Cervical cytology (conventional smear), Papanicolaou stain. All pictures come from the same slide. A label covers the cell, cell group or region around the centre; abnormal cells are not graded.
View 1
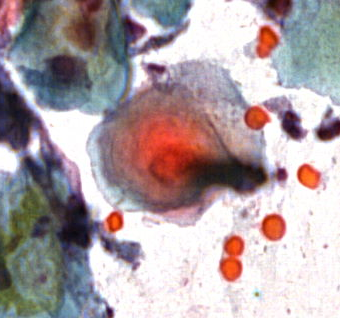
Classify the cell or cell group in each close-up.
Seen here: negative for intraepithelial lesion or malignancy (NILM).
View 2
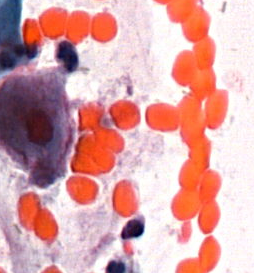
Classified as negative for intraepithelial lesion or malignancy (NILM).
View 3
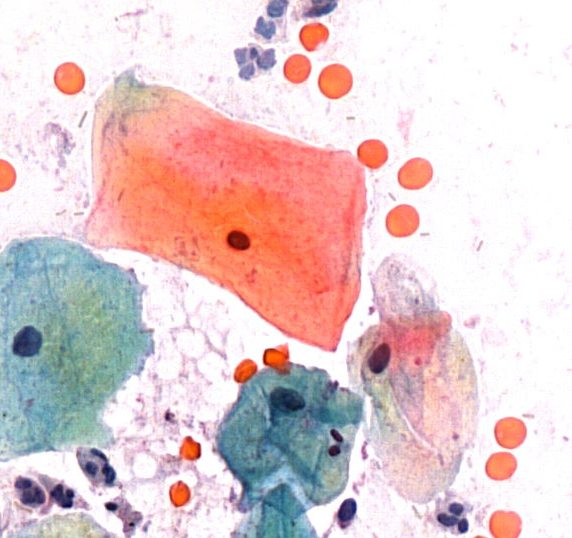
Classified as negative for intraepithelial lesion or malignancy (NILM).
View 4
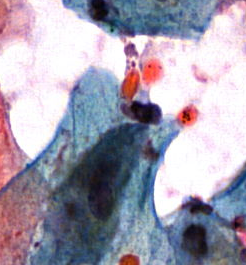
Interpretation: negative for intraepithelial lesion or malignancy (NILM).
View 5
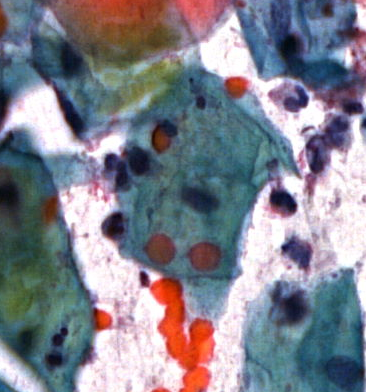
Classified as negative for intraepithelial lesion or malignancy (NILM).
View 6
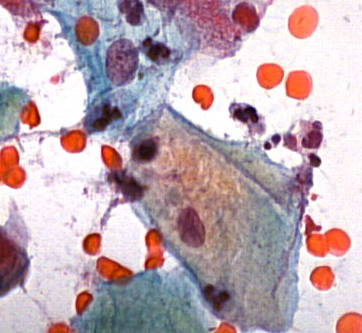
Classified as negative for intraepithelial lesion or malignancy (NILM).
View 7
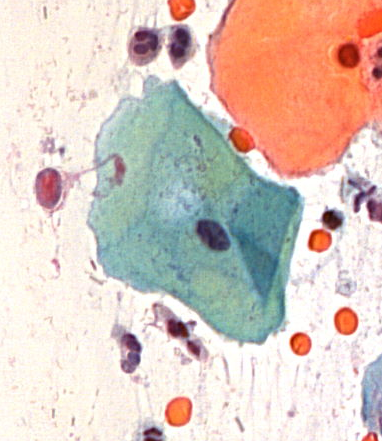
Classified as negative for intraepithelial lesion or malignancy (NILM).
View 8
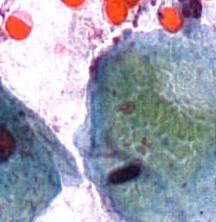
Seen here: negative for intraepithelial lesion or malignancy (NILM).